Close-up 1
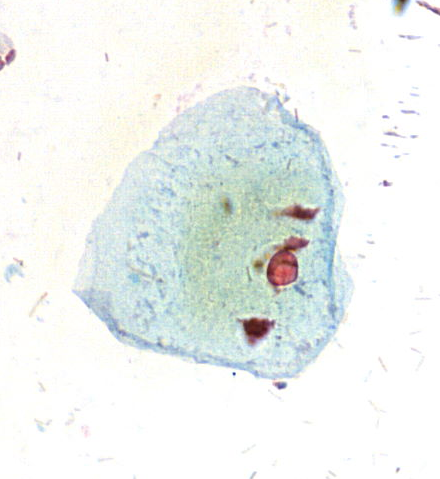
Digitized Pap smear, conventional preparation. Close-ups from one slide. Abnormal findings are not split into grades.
{"screening_result": "normal cells (NILM)"}
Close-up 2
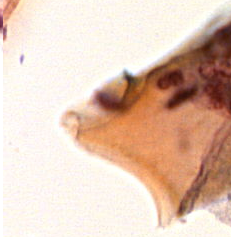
{"screening_result": "abnormal cells (epithelial cell abnormality)"}
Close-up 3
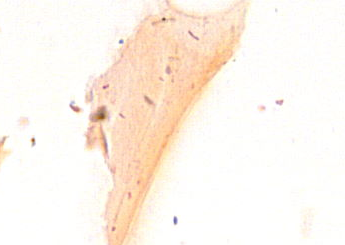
{"screening_result": "not interpretable"}
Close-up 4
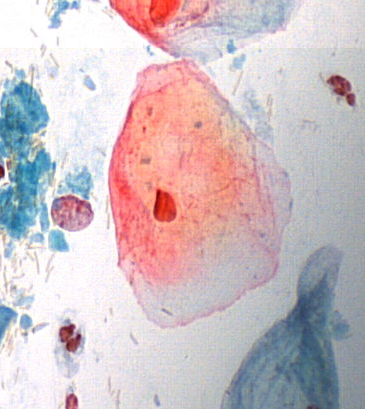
{"screening_result": "normal cells (NILM)"}
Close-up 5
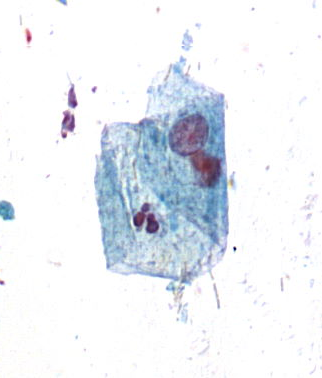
{"screening_result": "normal cells (NILM)"}
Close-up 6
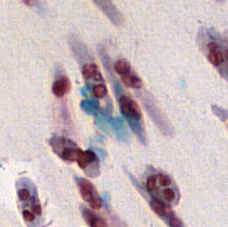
{"screening_result": "normal cells (NILM)"}
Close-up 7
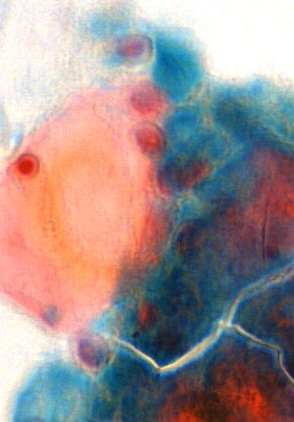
{"screening_result": "not interpretable"}
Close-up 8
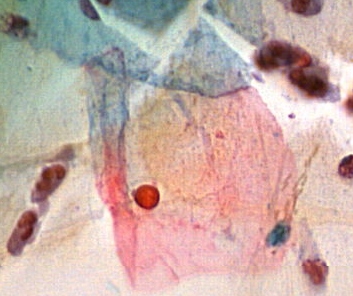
{"screening_result": "normal cells (NILM)"}